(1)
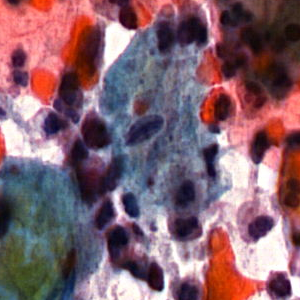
Digitized Pap smear, conventional preparation.
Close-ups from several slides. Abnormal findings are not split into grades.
Read as normal cells (NILM).
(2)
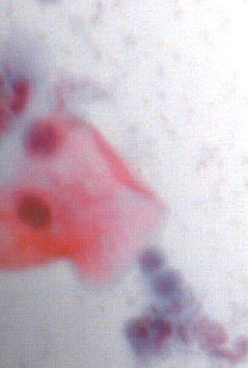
Seen here: not interpretable.
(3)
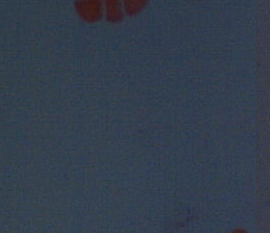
Interpretation: not interpretable.